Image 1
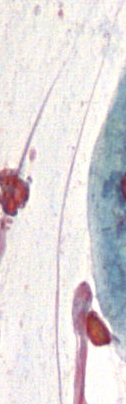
Cervical cytology (conventional smear), Papanicolaou stain.
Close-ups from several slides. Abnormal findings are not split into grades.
Interpretation: unsuitable for assessment.
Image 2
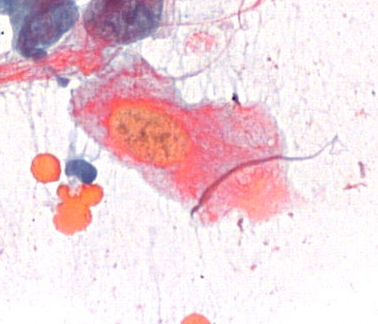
Seen here: abnormal epithelial cells.
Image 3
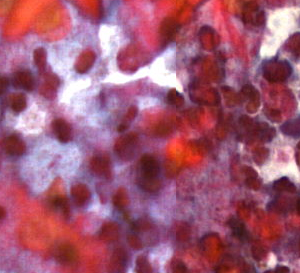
Read as unsuitable for assessment.
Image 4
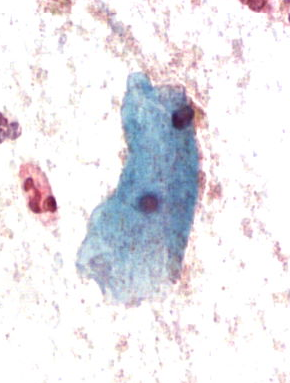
Interpretation: negative for intraepithelial lesion or malignancy (NILM).
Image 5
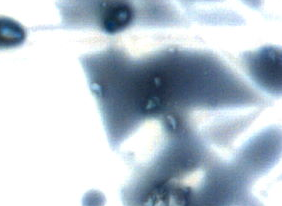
Interpretation: unsuitable for assessment.